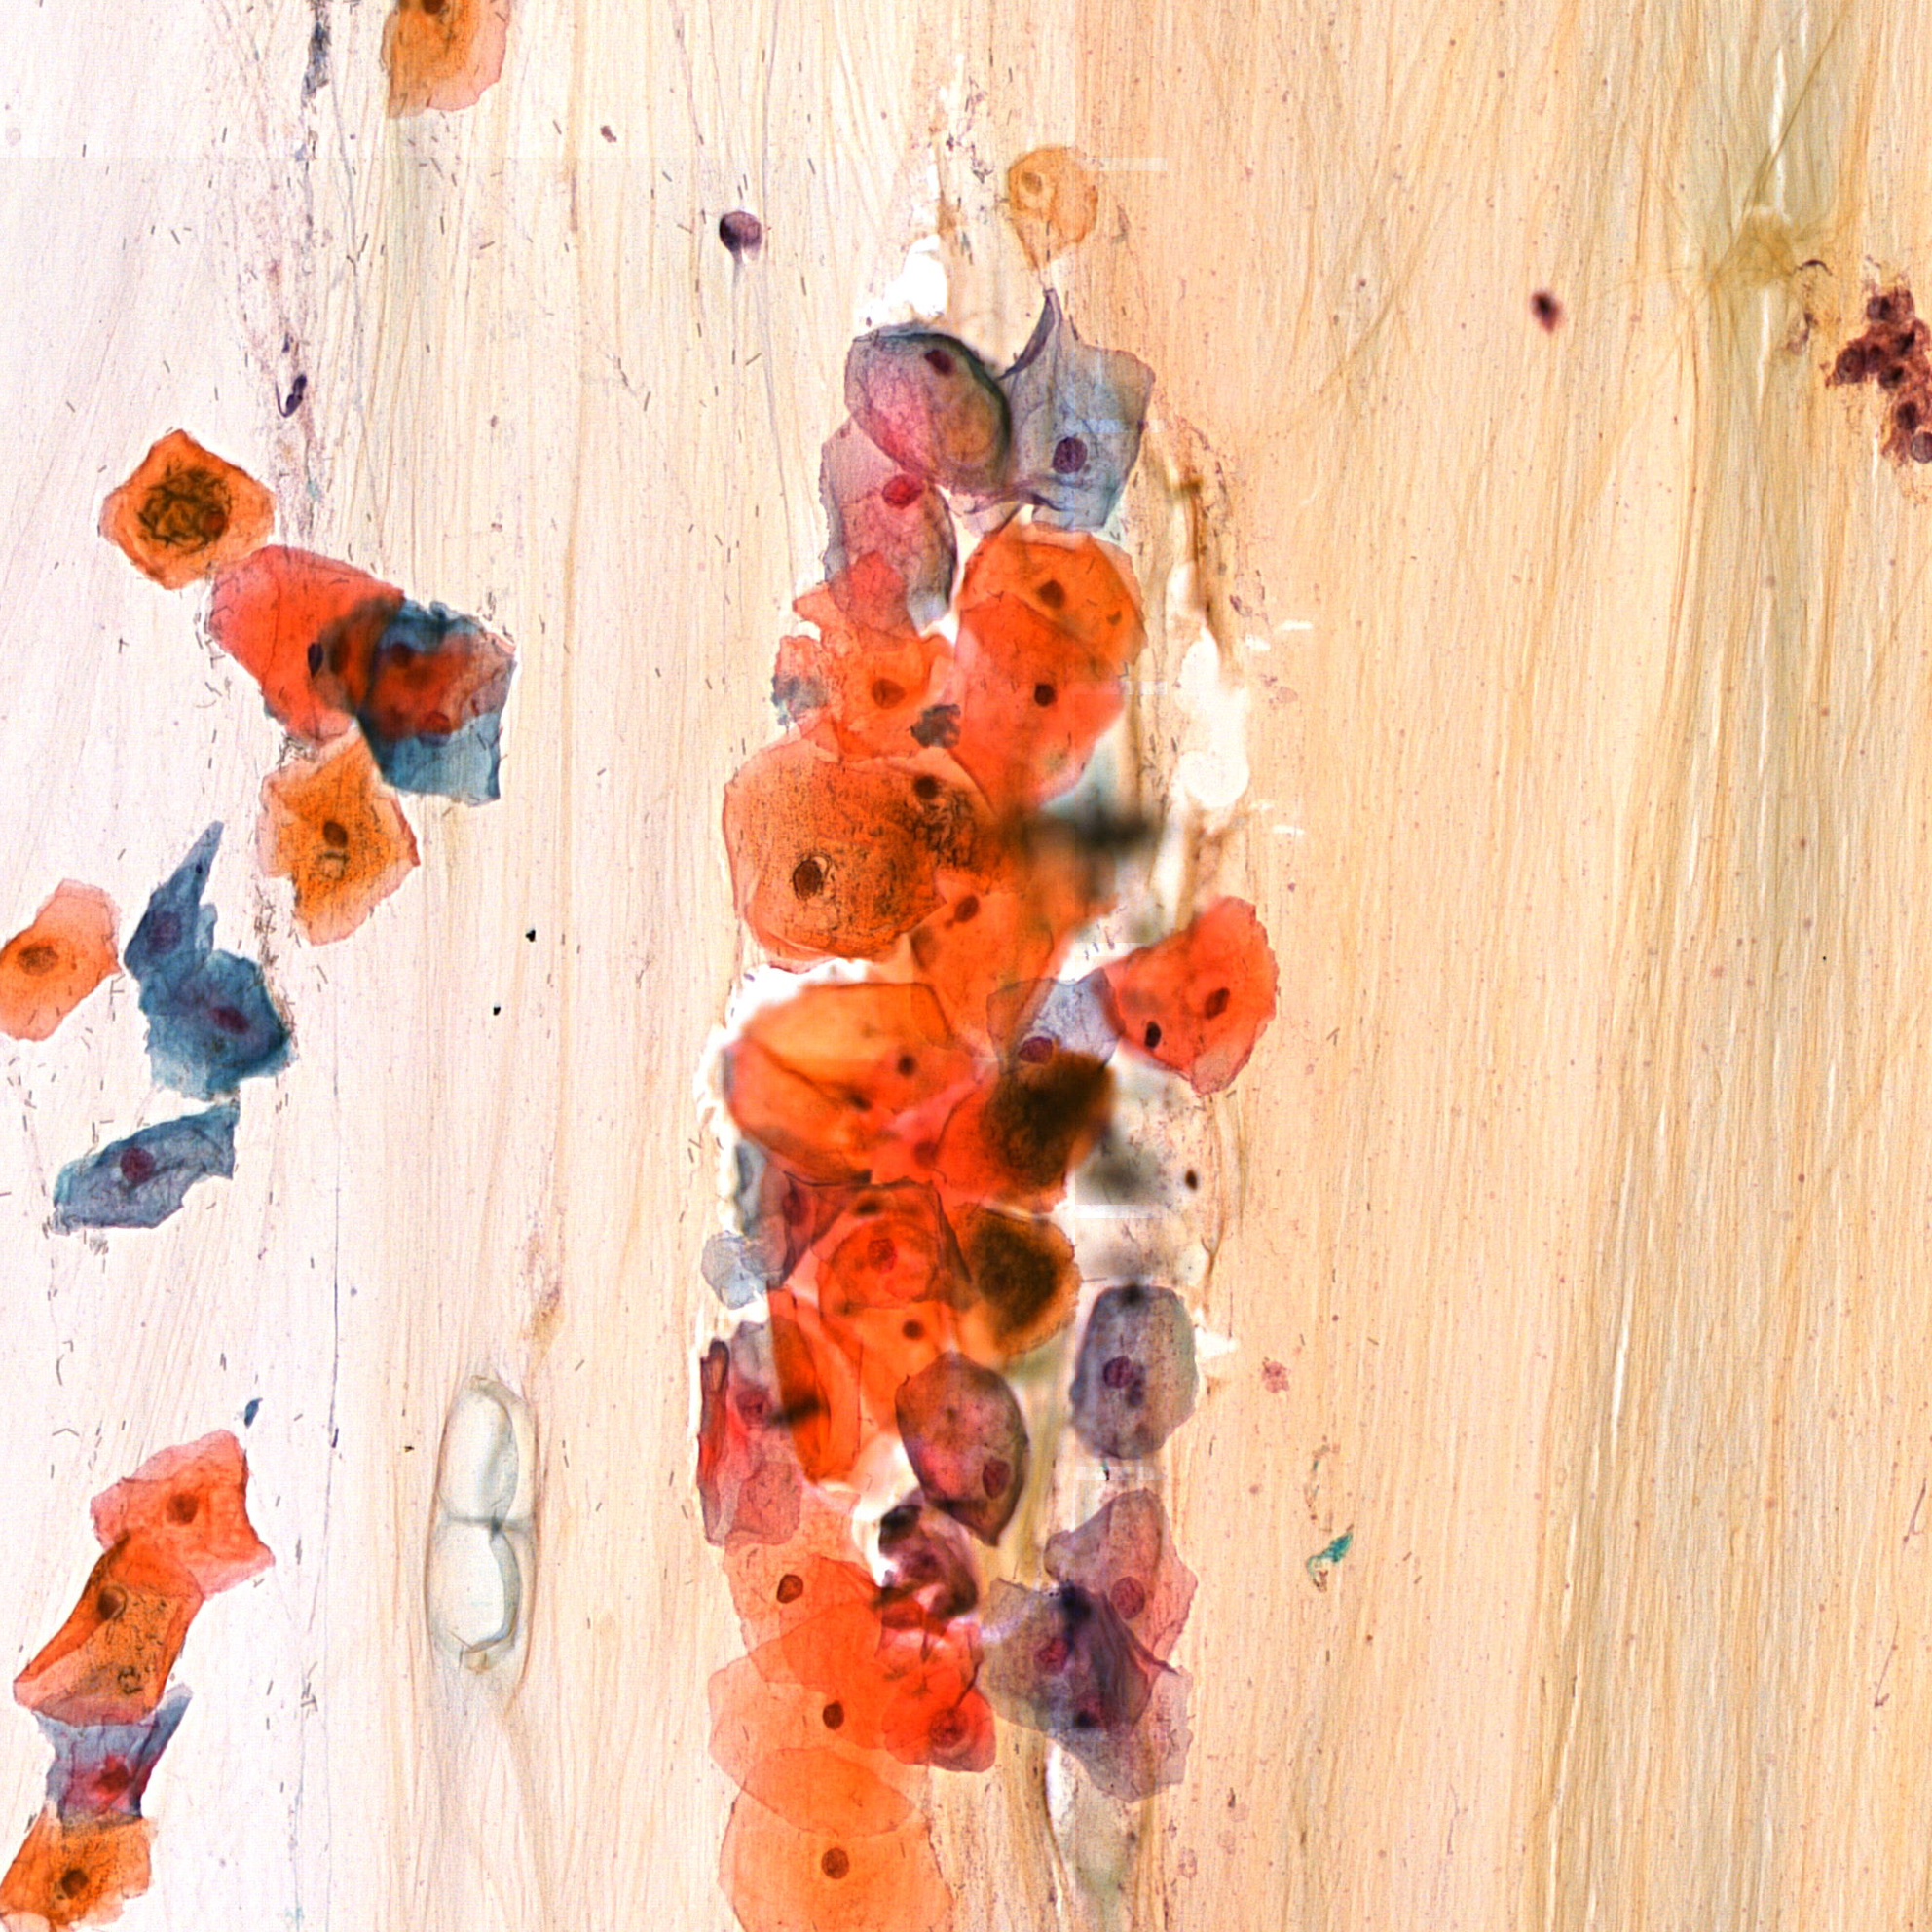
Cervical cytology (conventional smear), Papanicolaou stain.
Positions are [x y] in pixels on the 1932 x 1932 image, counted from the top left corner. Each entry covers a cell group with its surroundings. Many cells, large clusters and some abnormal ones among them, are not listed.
Negative for intraepithelial lesion or malignancy (NILM): [263 580]; [347 824]; [57 973]; [1199 998]; [211 1001]; [181 1597]; [83 1849]